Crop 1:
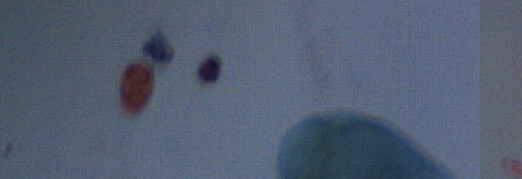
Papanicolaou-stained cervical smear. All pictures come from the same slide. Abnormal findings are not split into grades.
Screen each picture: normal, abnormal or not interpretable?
Interpretation: not interpretable.
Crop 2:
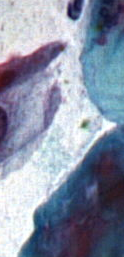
Abnormal cells (epithelial cell abnormality).
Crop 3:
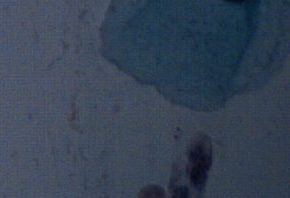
Interpretation: not interpretable.
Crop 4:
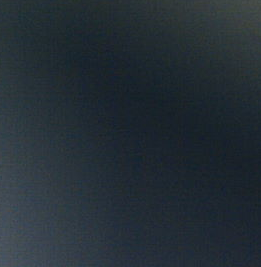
Classified as not interpretable.
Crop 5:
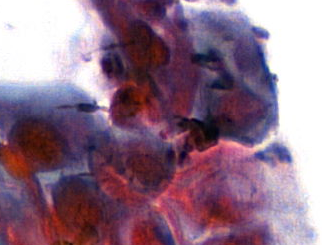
Classified as abnormal cells (epithelial cell abnormality).
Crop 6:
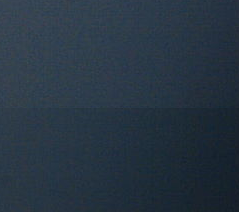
Classified as not interpretable.
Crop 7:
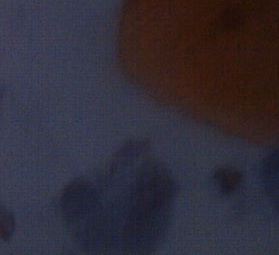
Seen here: not interpretable.
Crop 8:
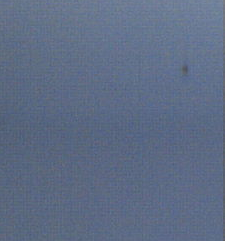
Seen here: not interpretable.